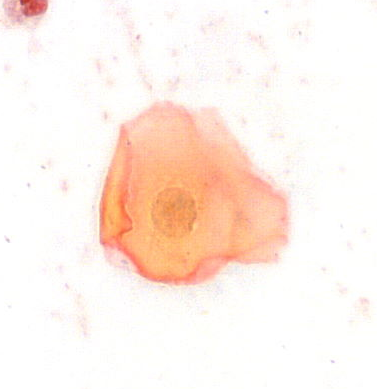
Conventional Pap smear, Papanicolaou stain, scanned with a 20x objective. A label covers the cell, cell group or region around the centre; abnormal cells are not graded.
Seen here: normal, NILM.